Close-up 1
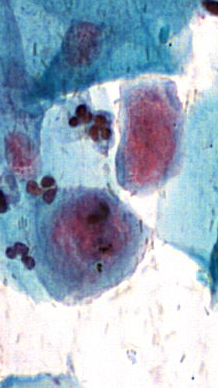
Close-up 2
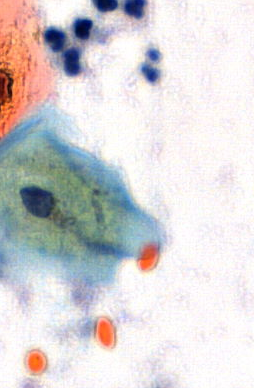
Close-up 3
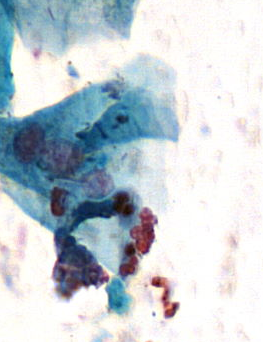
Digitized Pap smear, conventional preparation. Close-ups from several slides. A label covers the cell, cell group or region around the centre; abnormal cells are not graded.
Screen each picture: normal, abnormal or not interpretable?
Close-up 1: abnormal cells (epithelial cell abnormality)
Close-up 2: unsuitable for assessment
Close-up 3: abnormal cells (epithelial cell abnormality)